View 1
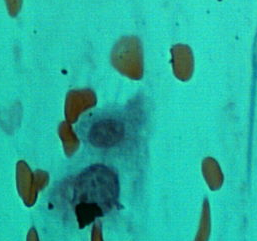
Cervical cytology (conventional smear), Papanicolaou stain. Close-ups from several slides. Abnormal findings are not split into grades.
Not interpretable.
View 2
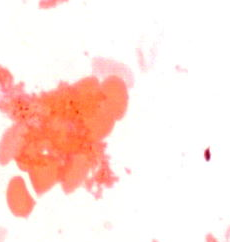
Classified as not interpretable.
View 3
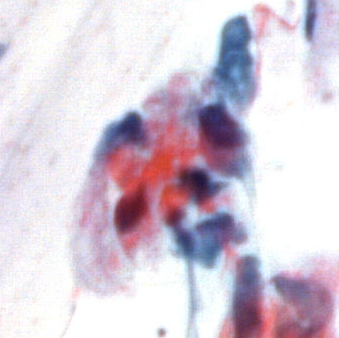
Not interpretable.